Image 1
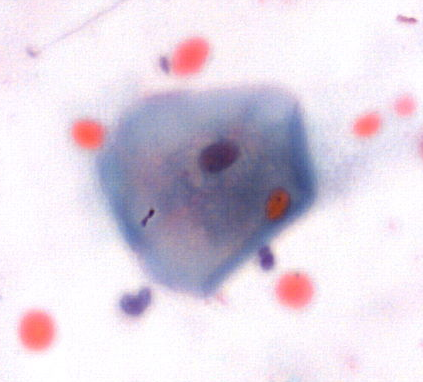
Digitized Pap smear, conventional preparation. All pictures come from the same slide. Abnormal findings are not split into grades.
Negative for intraepithelial lesion or malignancy (NILM).
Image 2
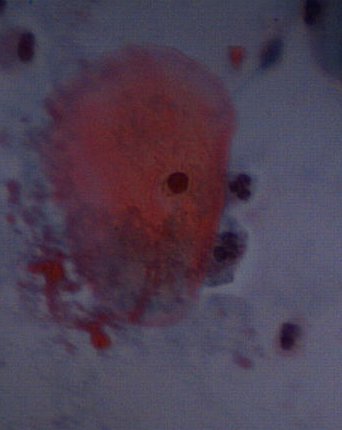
Read as negative for intraepithelial lesion or malignancy (NILM).
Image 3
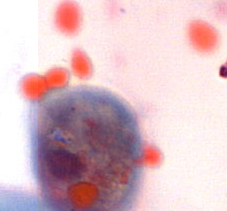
Negative for intraepithelial lesion or malignancy (NILM).
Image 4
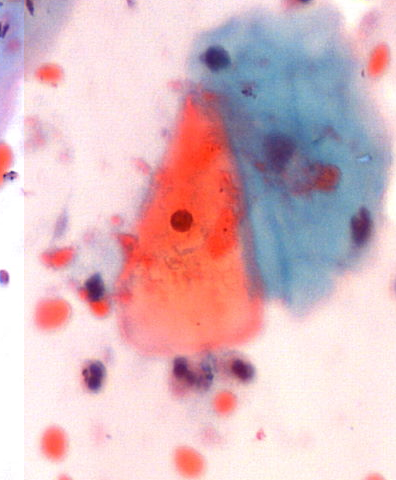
Seen here: negative for intraepithelial lesion or malignancy (NILM).
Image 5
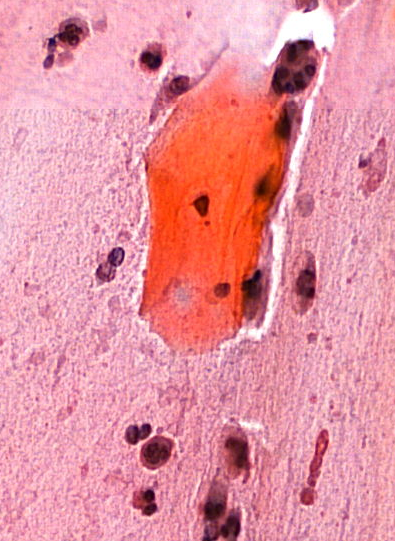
Negative for intraepithelial lesion or malignancy (NILM).